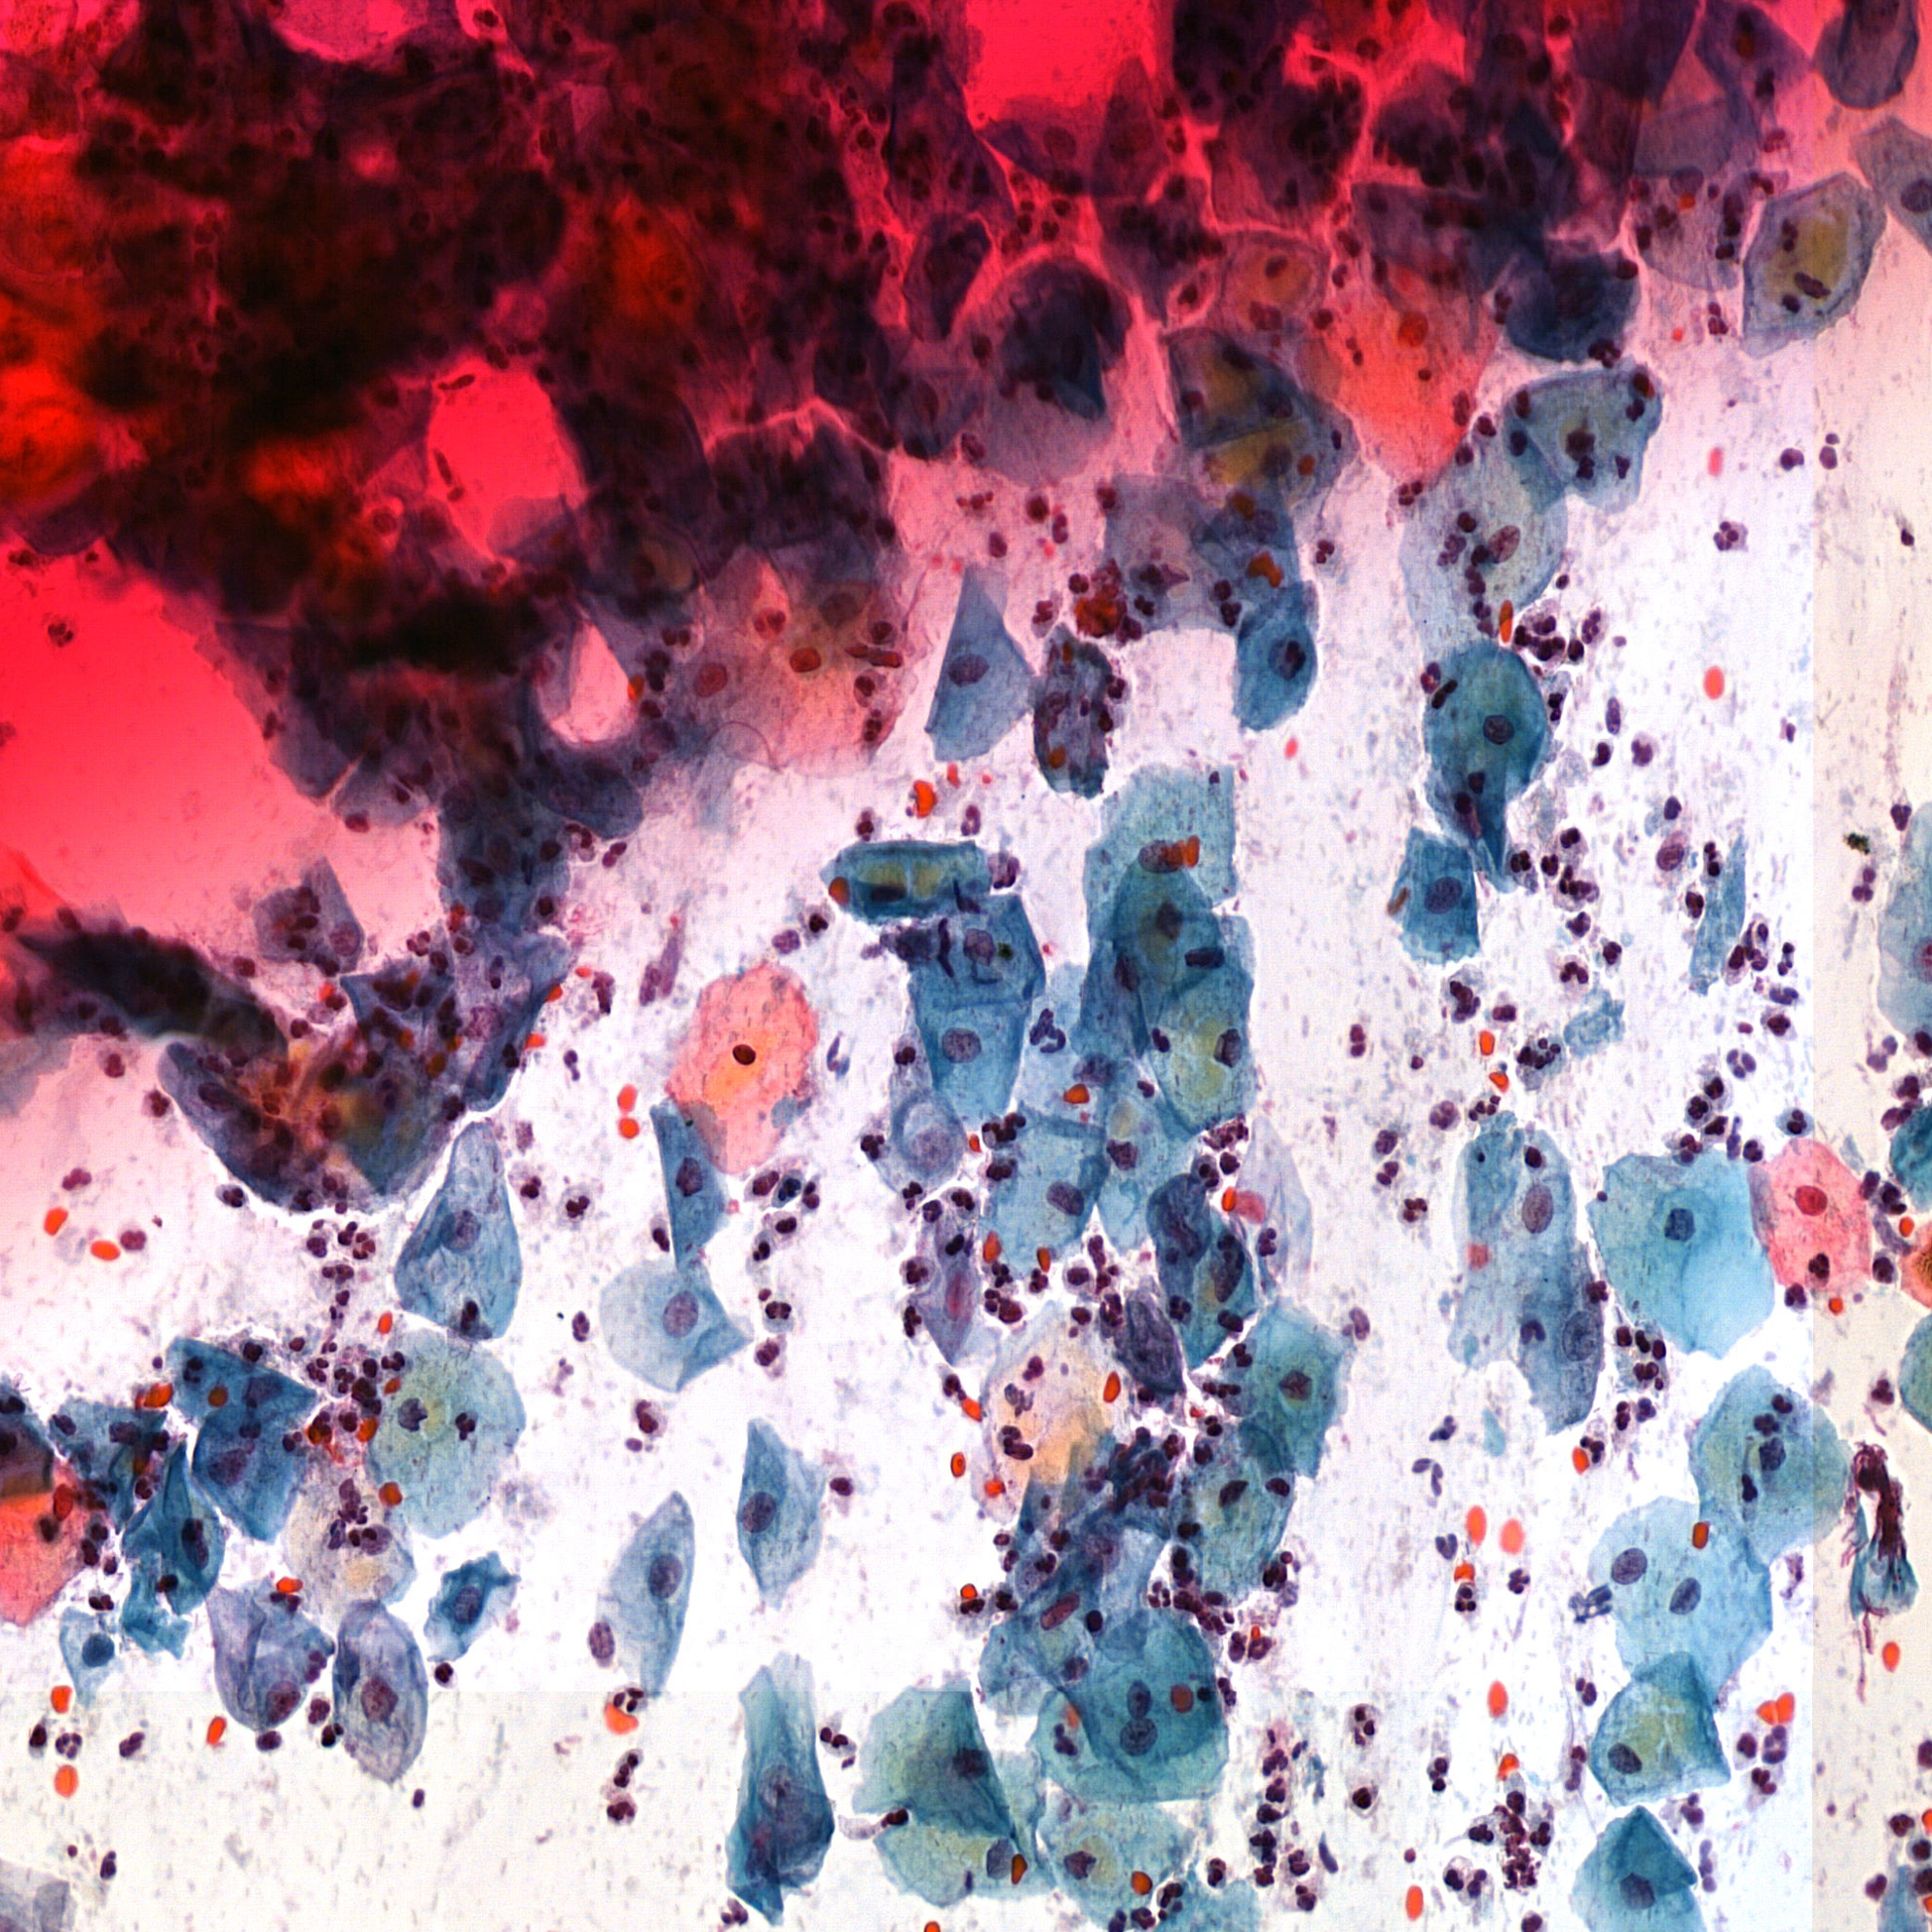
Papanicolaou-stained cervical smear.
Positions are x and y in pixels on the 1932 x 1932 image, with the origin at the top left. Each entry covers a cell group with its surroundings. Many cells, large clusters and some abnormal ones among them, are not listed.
1. Normal, NILM: x=1699, y=1248
2. Normal, NILM: x=1523, y=1273
3. Abnormal epithelial cells: x=1195, y=1310
4. Normal, NILM: x=443, y=1350
5. Abnormal epithelial cells: x=243, y=1435
6. Normal, NILM: x=1268, y=1455
7. Normal, NILM: x=783, y=1514
8. Abnormal epithelial cells: x=194, y=1554
9. Abnormal epithelial cells: x=275, y=1660
10. Normal, NILM: x=1109, y=1686
11. Abnormal epithelial cells: x=379, y=1696
12. Abnormal epithelial cells: x=780, y=1751
13. Normal, NILM: x=956, y=1765
14. Normal, NILM: x=1638, y=1879